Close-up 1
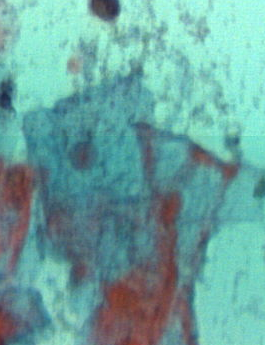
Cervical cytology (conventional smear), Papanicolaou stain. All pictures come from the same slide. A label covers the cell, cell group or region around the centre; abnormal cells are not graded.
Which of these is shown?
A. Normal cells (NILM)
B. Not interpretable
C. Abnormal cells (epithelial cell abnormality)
A. Normal cells (NILM)
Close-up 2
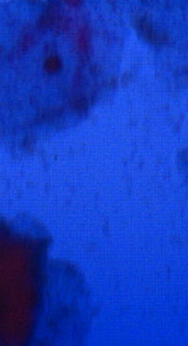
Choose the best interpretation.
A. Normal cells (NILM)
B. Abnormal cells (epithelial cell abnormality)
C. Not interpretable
C. Not interpretable
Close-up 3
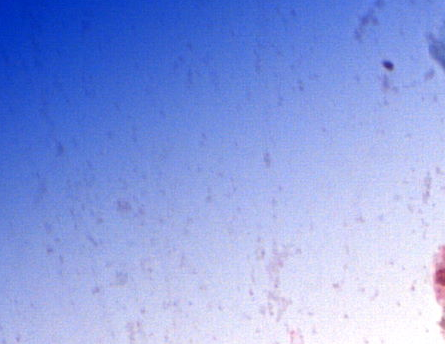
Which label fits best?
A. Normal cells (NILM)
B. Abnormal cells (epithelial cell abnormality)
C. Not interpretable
C. Not interpretable